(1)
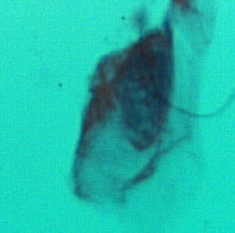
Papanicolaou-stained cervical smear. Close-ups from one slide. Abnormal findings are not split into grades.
Screening result: abnormal epithelial cells
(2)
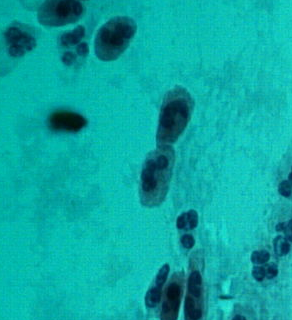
Screening result: unsuitable for assessment
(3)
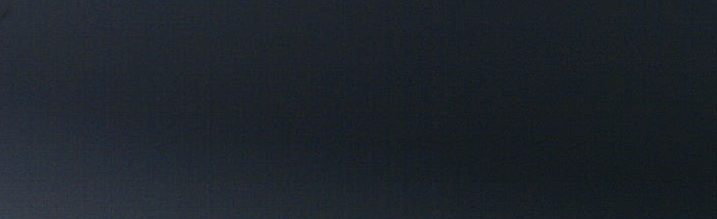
Screening result: unsuitable for assessment
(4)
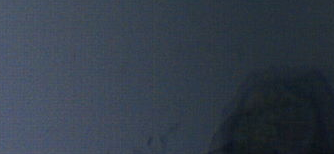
Screening result: unsuitable for assessment
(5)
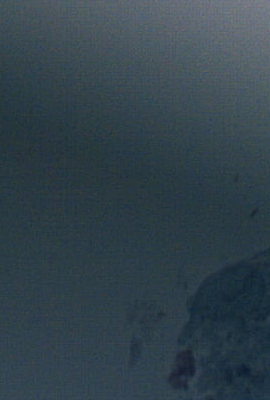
Screening result: unsuitable for assessment